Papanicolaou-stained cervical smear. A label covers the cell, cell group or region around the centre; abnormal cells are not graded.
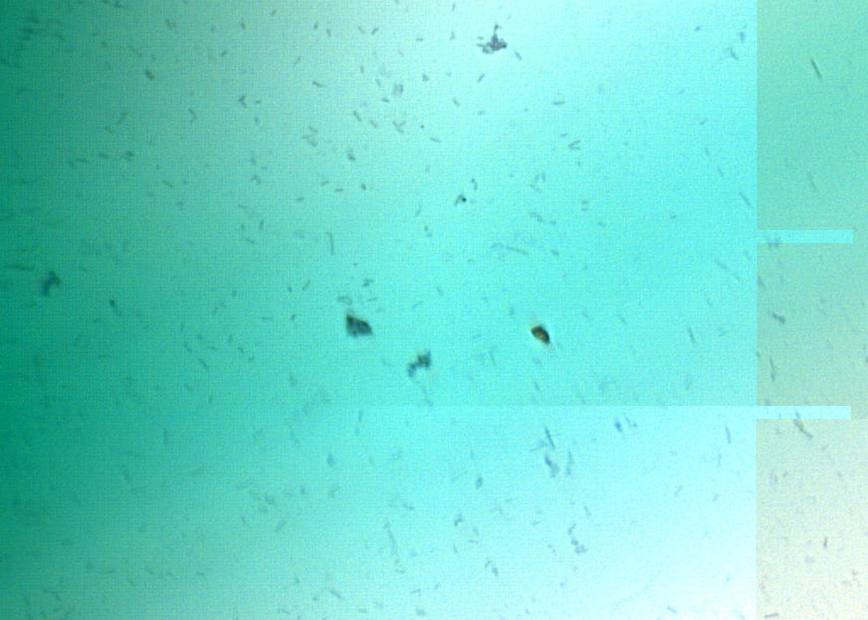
Screening result: unsuitable for assessment